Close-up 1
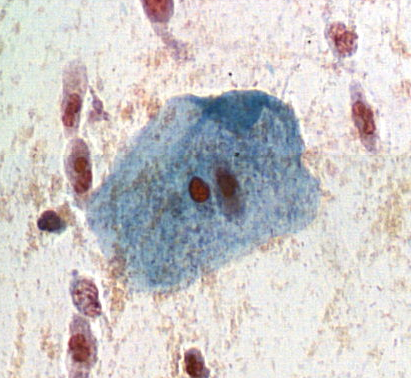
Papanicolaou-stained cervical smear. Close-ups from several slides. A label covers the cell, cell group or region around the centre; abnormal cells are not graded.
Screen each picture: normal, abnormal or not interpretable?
Interpretation: normal cells (NILM).
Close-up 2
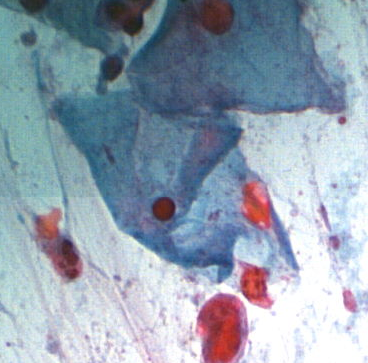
Normal cells (NILM).
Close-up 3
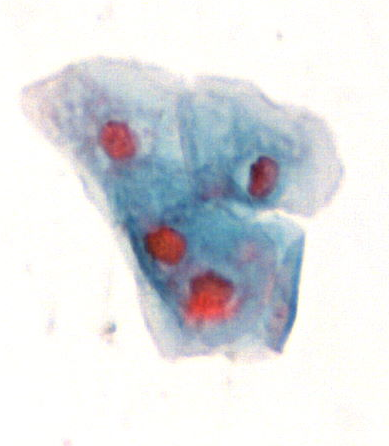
Seen here: normal cells (NILM).
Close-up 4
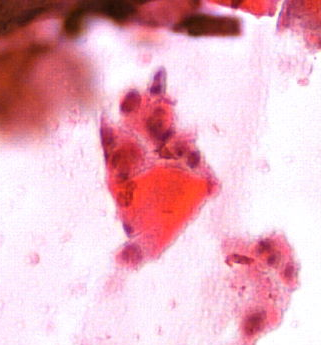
Interpretation: unsuitable for assessment.
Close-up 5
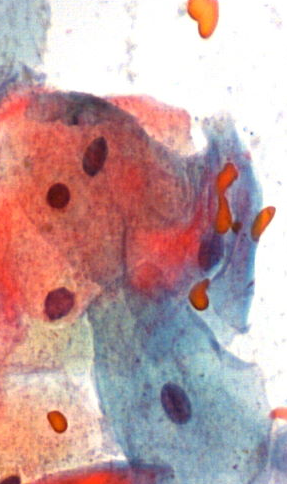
Classified as normal cells (NILM).
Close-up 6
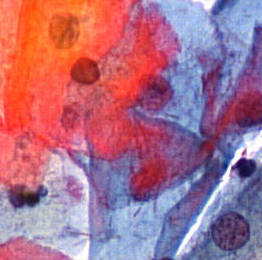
Seen here: normal cells (NILM).